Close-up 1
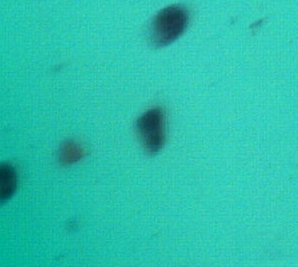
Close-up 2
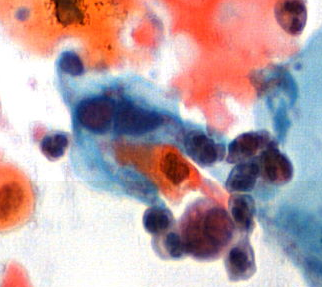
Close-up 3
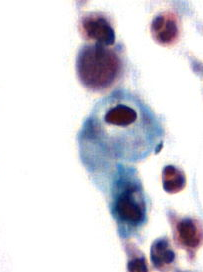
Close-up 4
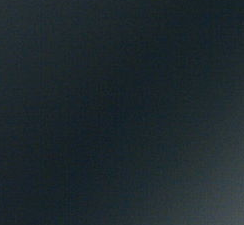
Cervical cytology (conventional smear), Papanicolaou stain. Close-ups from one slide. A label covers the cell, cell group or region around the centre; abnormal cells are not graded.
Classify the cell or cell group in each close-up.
Close-up 1: unsuitable for assessment
Close-up 2: abnormal epithelial cells
Close-up 3: abnormal epithelial cells
Close-up 4: unsuitable for assessment